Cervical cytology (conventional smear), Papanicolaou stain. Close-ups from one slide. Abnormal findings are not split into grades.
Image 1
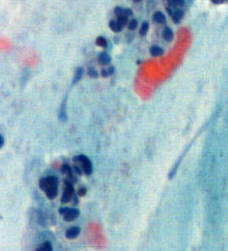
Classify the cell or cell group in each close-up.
Read as not suitable for evaluation.
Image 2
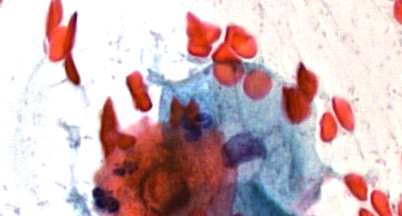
Classified as abnormal cells (epithelial cell abnormality).
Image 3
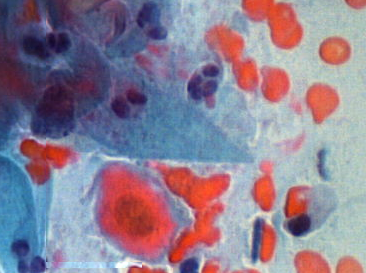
Read as abnormal cells (epithelial cell abnormality).
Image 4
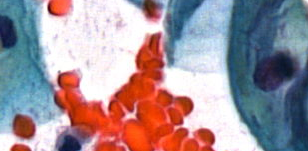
Interpretation: negative for intraepithelial lesion or malignancy (NILM).
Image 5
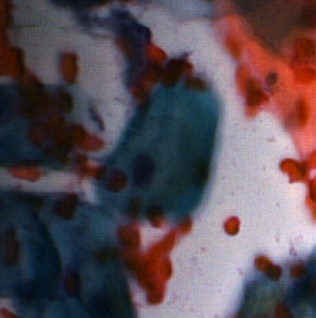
Classified as negative for intraepithelial lesion or malignancy (NILM).